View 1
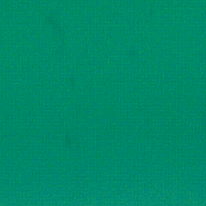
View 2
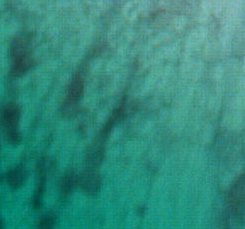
Digitized Pap smear, conventional preparation.
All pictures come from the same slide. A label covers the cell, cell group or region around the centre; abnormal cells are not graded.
View 1: unsuitable for assessment
View 2: unsuitable for assessment